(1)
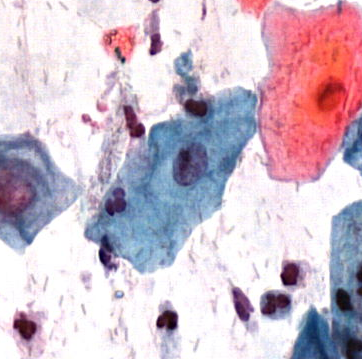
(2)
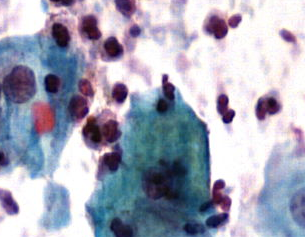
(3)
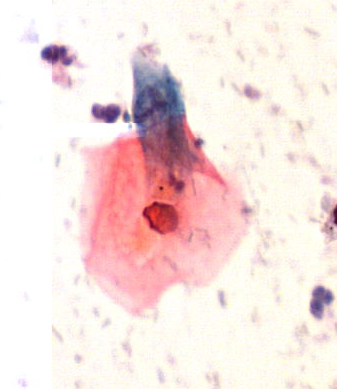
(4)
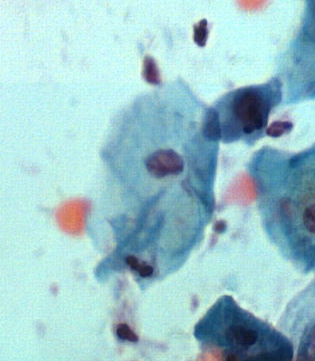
Papanicolaou-stained cervical smear.
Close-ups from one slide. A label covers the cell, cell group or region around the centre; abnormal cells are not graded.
{"image_1": "normal cells (NILM)", "image_2": "normal cells (NILM)", "image_3": "normal cells (NILM)", "image_4": "normal cells (NILM)"}